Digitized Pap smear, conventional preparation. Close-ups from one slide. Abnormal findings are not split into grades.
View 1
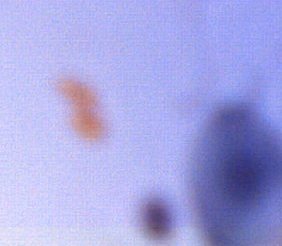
Seen here: not suitable for evaluation.
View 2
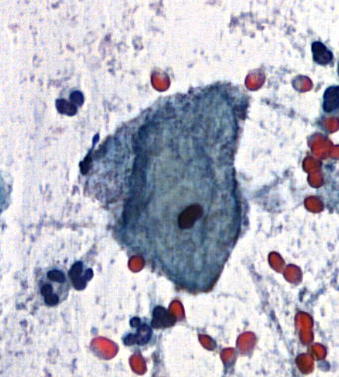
Classified as normal cells (NILM).
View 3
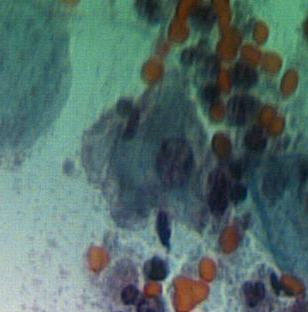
Read as not suitable for evaluation.
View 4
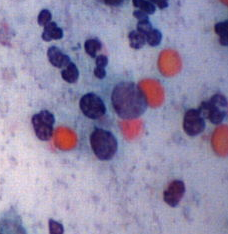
Interpretation: not suitable for evaluation.
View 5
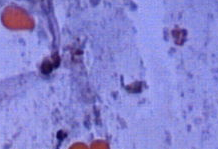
Read as not suitable for evaluation.
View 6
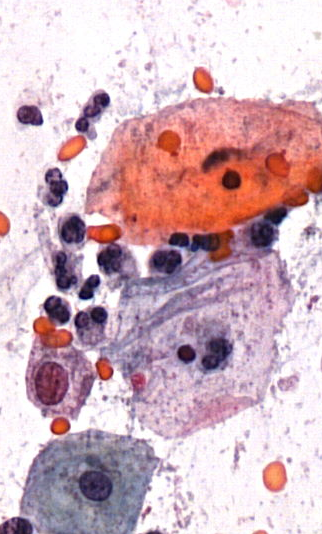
Epithelial cell abnormality.